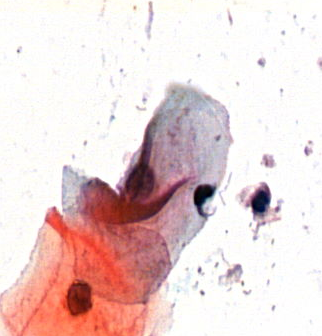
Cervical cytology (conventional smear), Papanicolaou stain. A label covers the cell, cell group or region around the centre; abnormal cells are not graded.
Screening result: normal, NILM